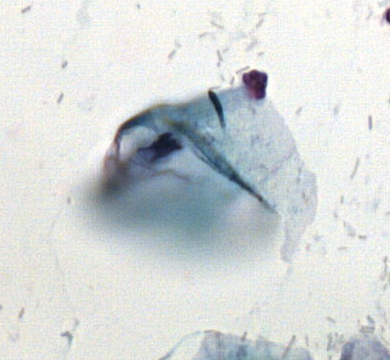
Conventional Pap smear, Papanicolaou stain, scanned with a 20x objective.
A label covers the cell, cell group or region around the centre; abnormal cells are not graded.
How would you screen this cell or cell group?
Not suitable for evaluation.